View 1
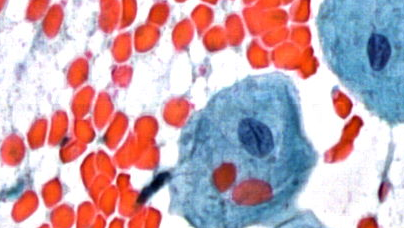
Digitized Pap smear, conventional preparation.
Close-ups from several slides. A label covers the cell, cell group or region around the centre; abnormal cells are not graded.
Seen here: normal, NILM.
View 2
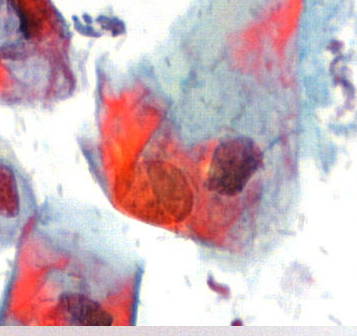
Classified as abnormal cells (epithelial cell abnormality).